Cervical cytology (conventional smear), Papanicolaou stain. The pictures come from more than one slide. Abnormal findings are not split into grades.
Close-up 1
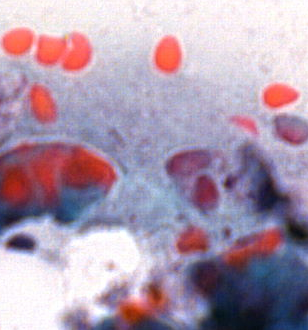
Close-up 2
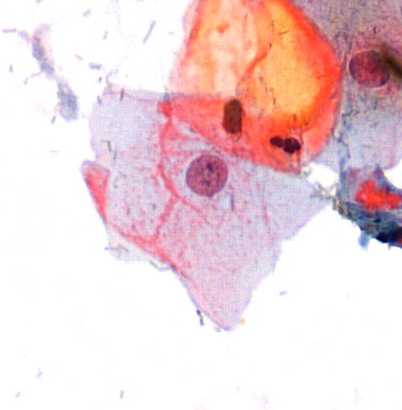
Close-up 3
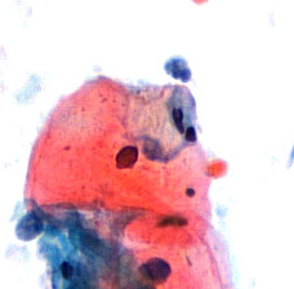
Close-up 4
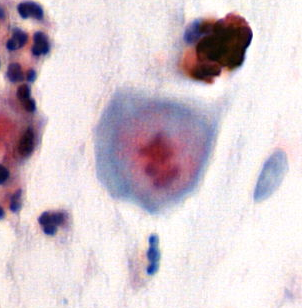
Close-up 1: unsuitable for assessment
Close-up 2: negative for intraepithelial lesion or malignancy (NILM)
Close-up 3: negative for intraepithelial lesion or malignancy (NILM)
Close-up 4: unsuitable for assessment